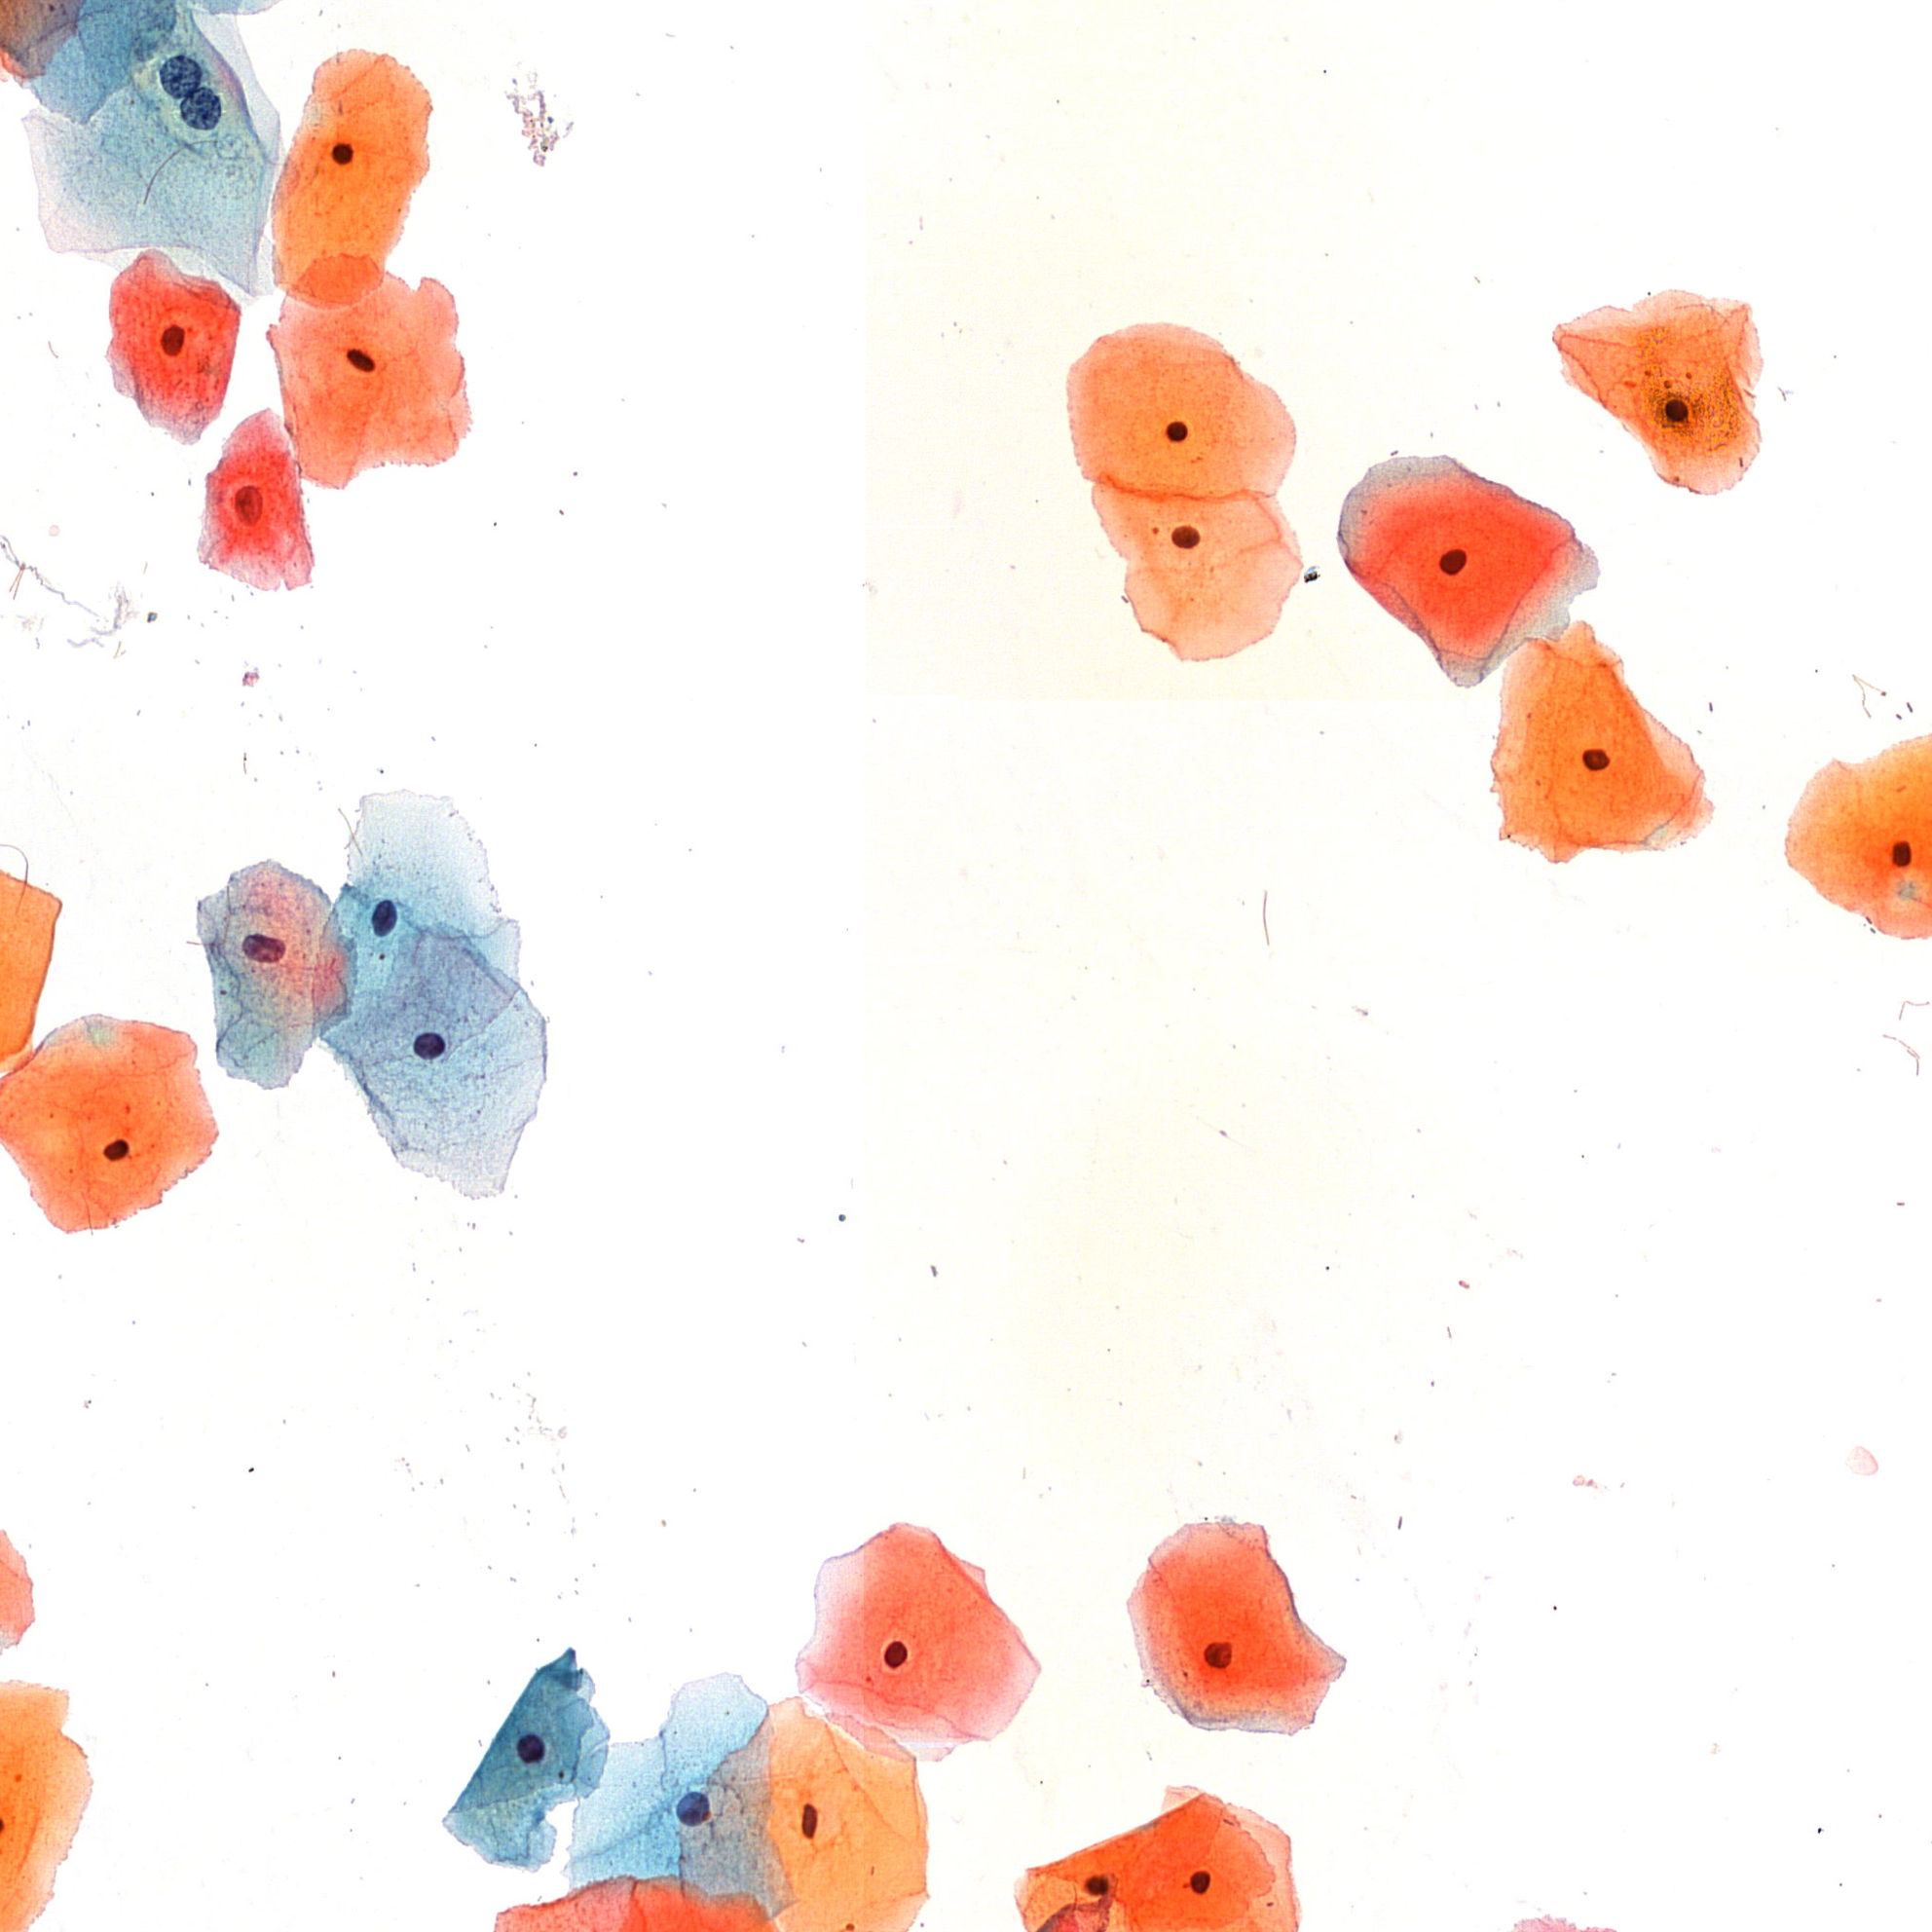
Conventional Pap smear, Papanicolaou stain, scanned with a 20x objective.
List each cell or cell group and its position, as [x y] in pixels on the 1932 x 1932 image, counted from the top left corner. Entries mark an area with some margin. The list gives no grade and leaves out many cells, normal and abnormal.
Abnormal epithelial cells: [106 51]
Negative for intraepithelial lesion or malignancy (NILM): [174 343]; [1662 397]; [1178 488]; [1861 844]; [375 1018]; [1233 1629]; [928 1632]; [1156 1873]